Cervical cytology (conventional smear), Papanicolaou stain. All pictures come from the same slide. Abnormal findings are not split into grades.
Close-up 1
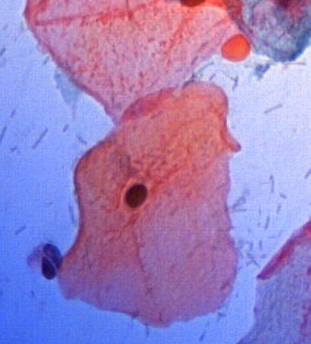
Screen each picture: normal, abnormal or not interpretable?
Negative for intraepithelial lesion or malignancy (NILM).
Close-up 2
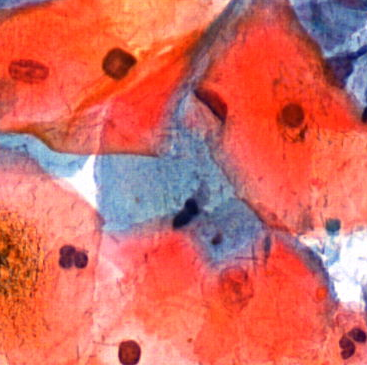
Negative for intraepithelial lesion or malignancy (NILM).